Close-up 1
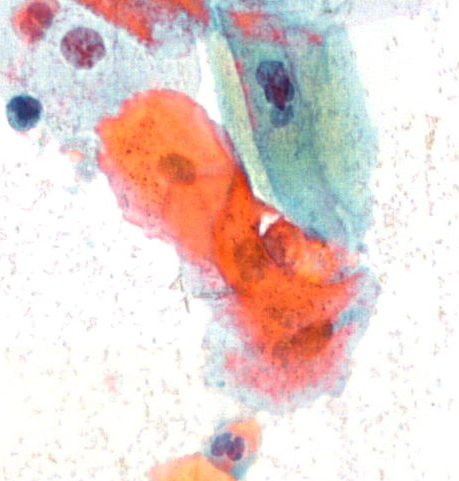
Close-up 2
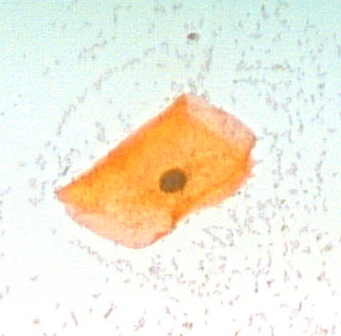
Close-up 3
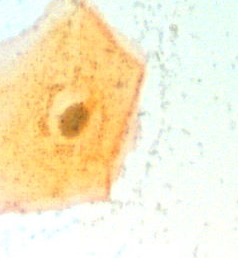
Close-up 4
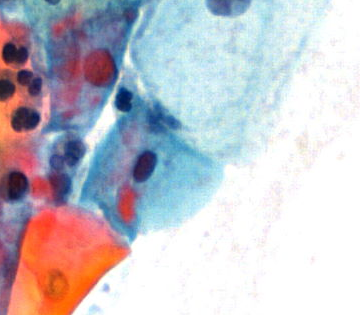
Cervical cytology (conventional smear), Papanicolaou stain.
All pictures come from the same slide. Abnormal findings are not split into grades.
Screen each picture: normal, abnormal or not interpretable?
Close-up 1: negative for intraepithelial lesion or malignancy (NILM)
Close-up 2: negative for intraepithelial lesion or malignancy (NILM)
Close-up 3: negative for intraepithelial lesion or malignancy (NILM)
Close-up 4: negative for intraepithelial lesion or malignancy (NILM)